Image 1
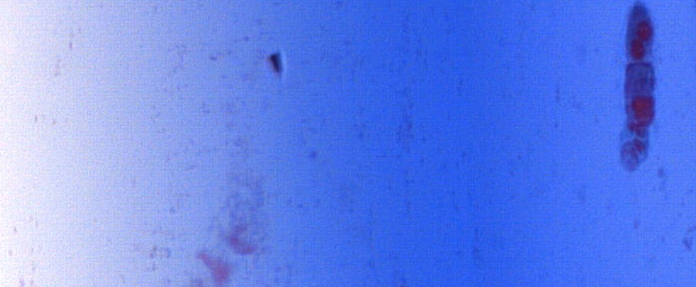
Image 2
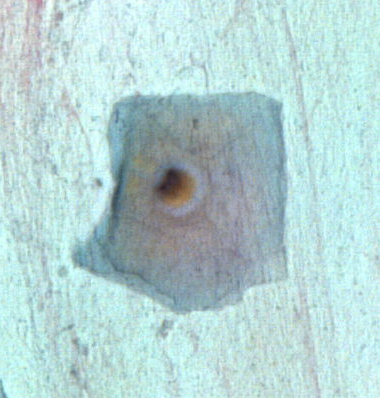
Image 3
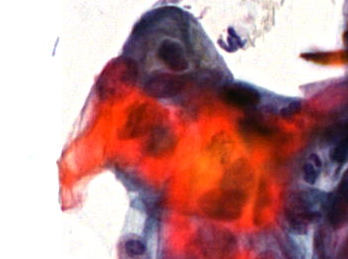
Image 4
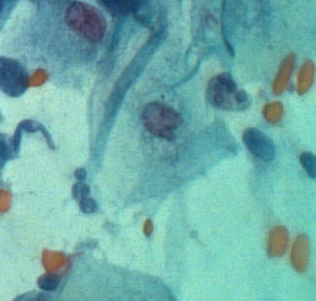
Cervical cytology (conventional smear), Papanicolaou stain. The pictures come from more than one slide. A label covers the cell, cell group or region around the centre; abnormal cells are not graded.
Image 1: not suitable for evaluation
Image 2: negative for intraepithelial lesion or malignancy (NILM)
Image 3: abnormal epithelial cells
Image 4: negative for intraepithelial lesion or malignancy (NILM)